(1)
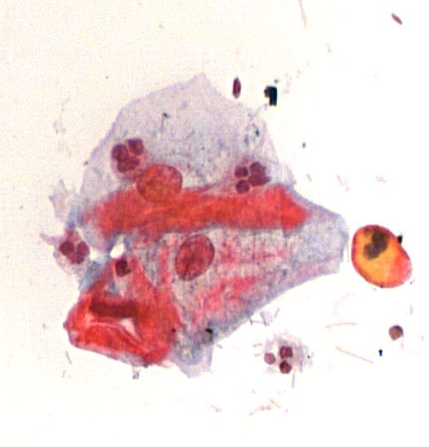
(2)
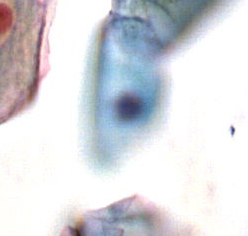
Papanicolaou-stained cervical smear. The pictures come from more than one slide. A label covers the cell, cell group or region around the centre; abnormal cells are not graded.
Image 1: normal, NILM
Image 2: not interpretable